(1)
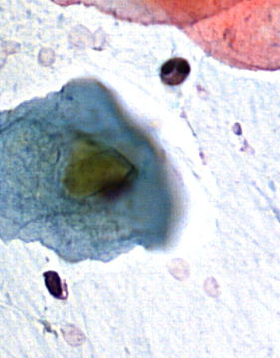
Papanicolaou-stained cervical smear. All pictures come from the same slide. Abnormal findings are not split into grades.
Interpretation: unsuitable for assessment.
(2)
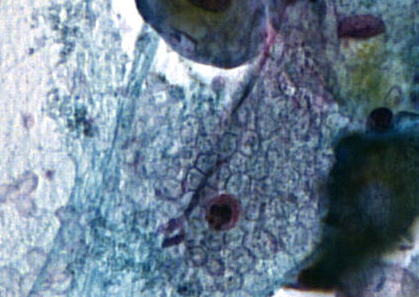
Interpretation: unsuitable for assessment.
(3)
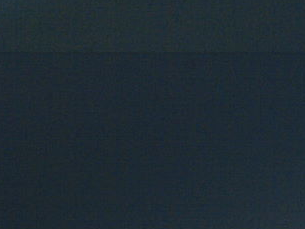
Read as unsuitable for assessment.
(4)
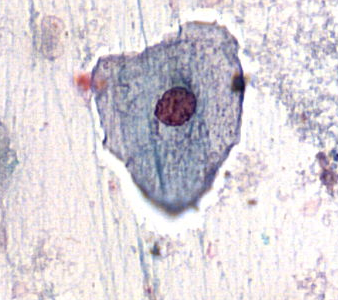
Abnormal epithelial cells.
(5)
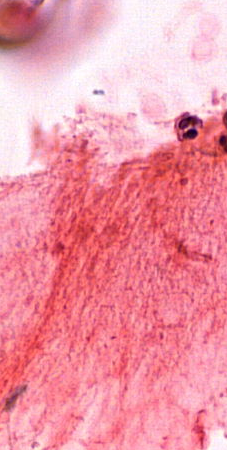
Classified as unsuitable for assessment.
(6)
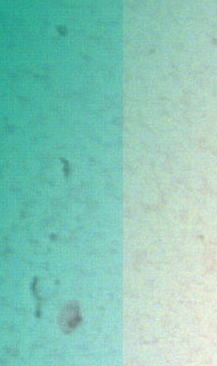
Interpretation: unsuitable for assessment.
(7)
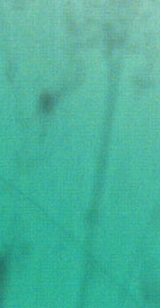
Read as unsuitable for assessment.
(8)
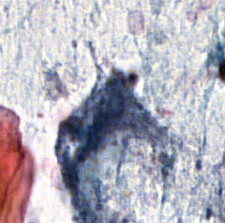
Classified as unsuitable for assessment.